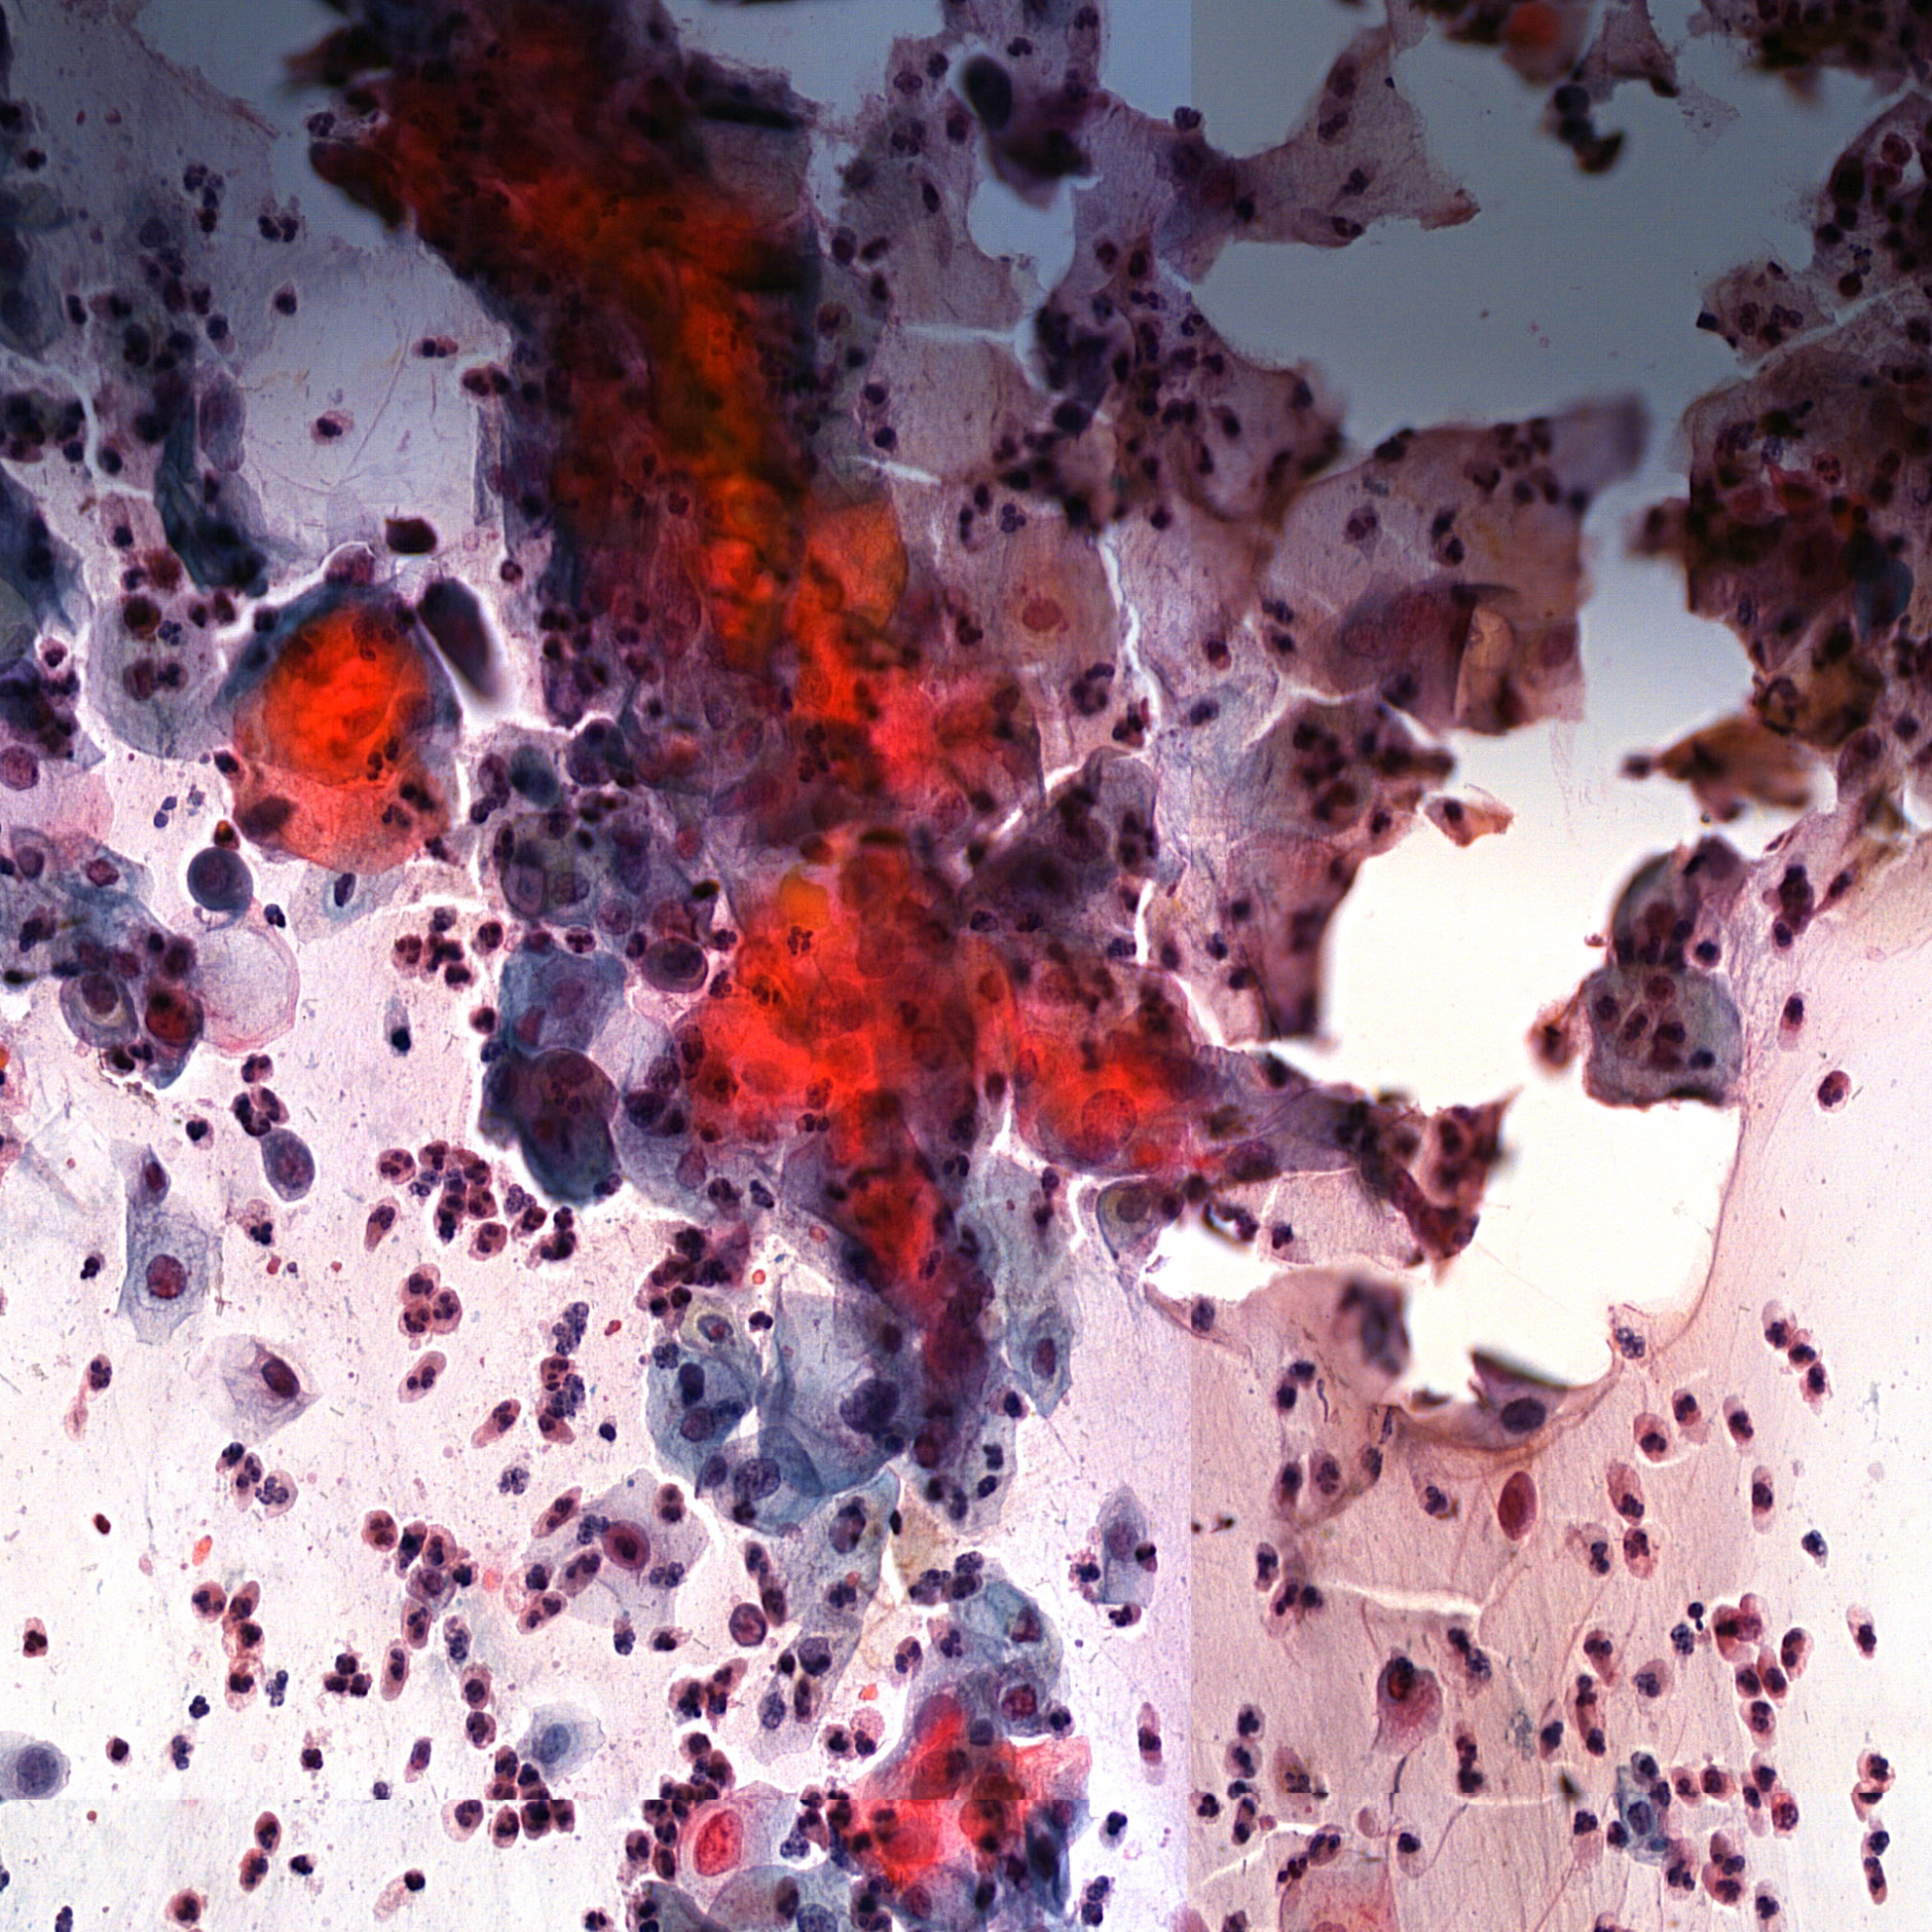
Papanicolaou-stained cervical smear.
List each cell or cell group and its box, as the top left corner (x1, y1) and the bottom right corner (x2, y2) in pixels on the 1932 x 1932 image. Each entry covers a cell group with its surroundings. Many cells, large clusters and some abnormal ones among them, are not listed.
Not interpretable: x1=1146, y1=456, x2=1423, y2=714; x1=1680, y1=660, x2=1911, y2=896; x1=1258, y1=1045, x2=1483, y2=1280; x1=1041, y1=1571, x2=1425, y2=1931